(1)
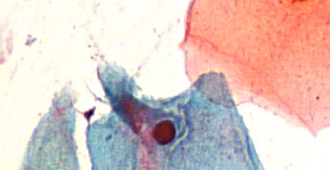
Digitized Pap smear, conventional preparation.
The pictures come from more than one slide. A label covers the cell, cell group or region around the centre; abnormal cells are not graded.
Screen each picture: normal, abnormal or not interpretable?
Interpretation: negative for intraepithelial lesion or malignancy (NILM).
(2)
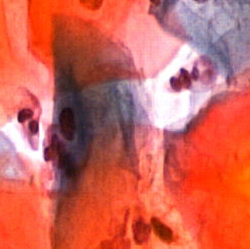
Interpretation: unsuitable for assessment.
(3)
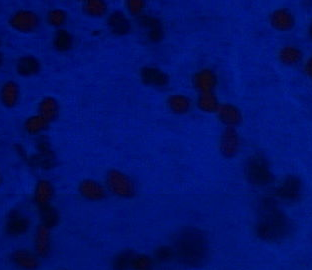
Seen here: unsuitable for assessment.
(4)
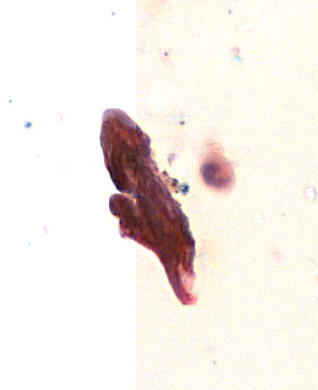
Classified as unsuitable for assessment.